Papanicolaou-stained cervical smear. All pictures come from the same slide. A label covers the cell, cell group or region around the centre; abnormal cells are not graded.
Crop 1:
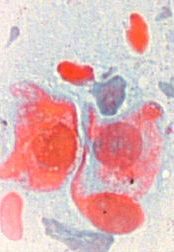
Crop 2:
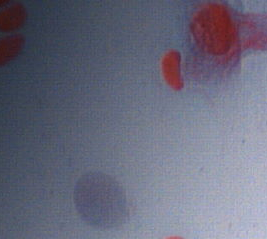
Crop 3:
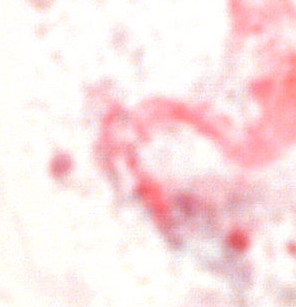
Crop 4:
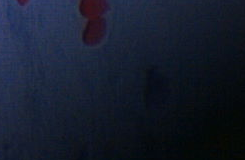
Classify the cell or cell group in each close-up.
Crop 1: no epithelial abnormality (NILM)
Crop 2: unsuitable for assessment
Crop 3: abnormal cells (epithelial cell abnormality)
Crop 4: unsuitable for assessment